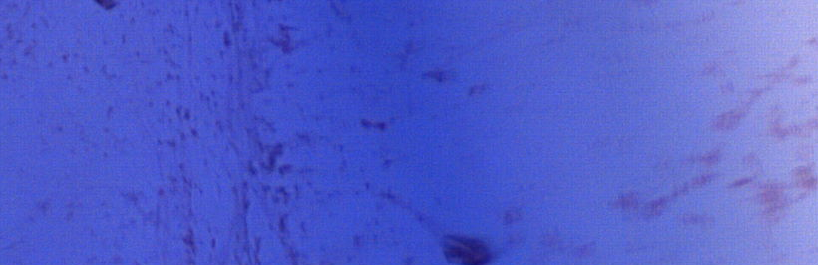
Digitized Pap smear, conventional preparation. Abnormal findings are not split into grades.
{"screening_result": "not interpretable"}